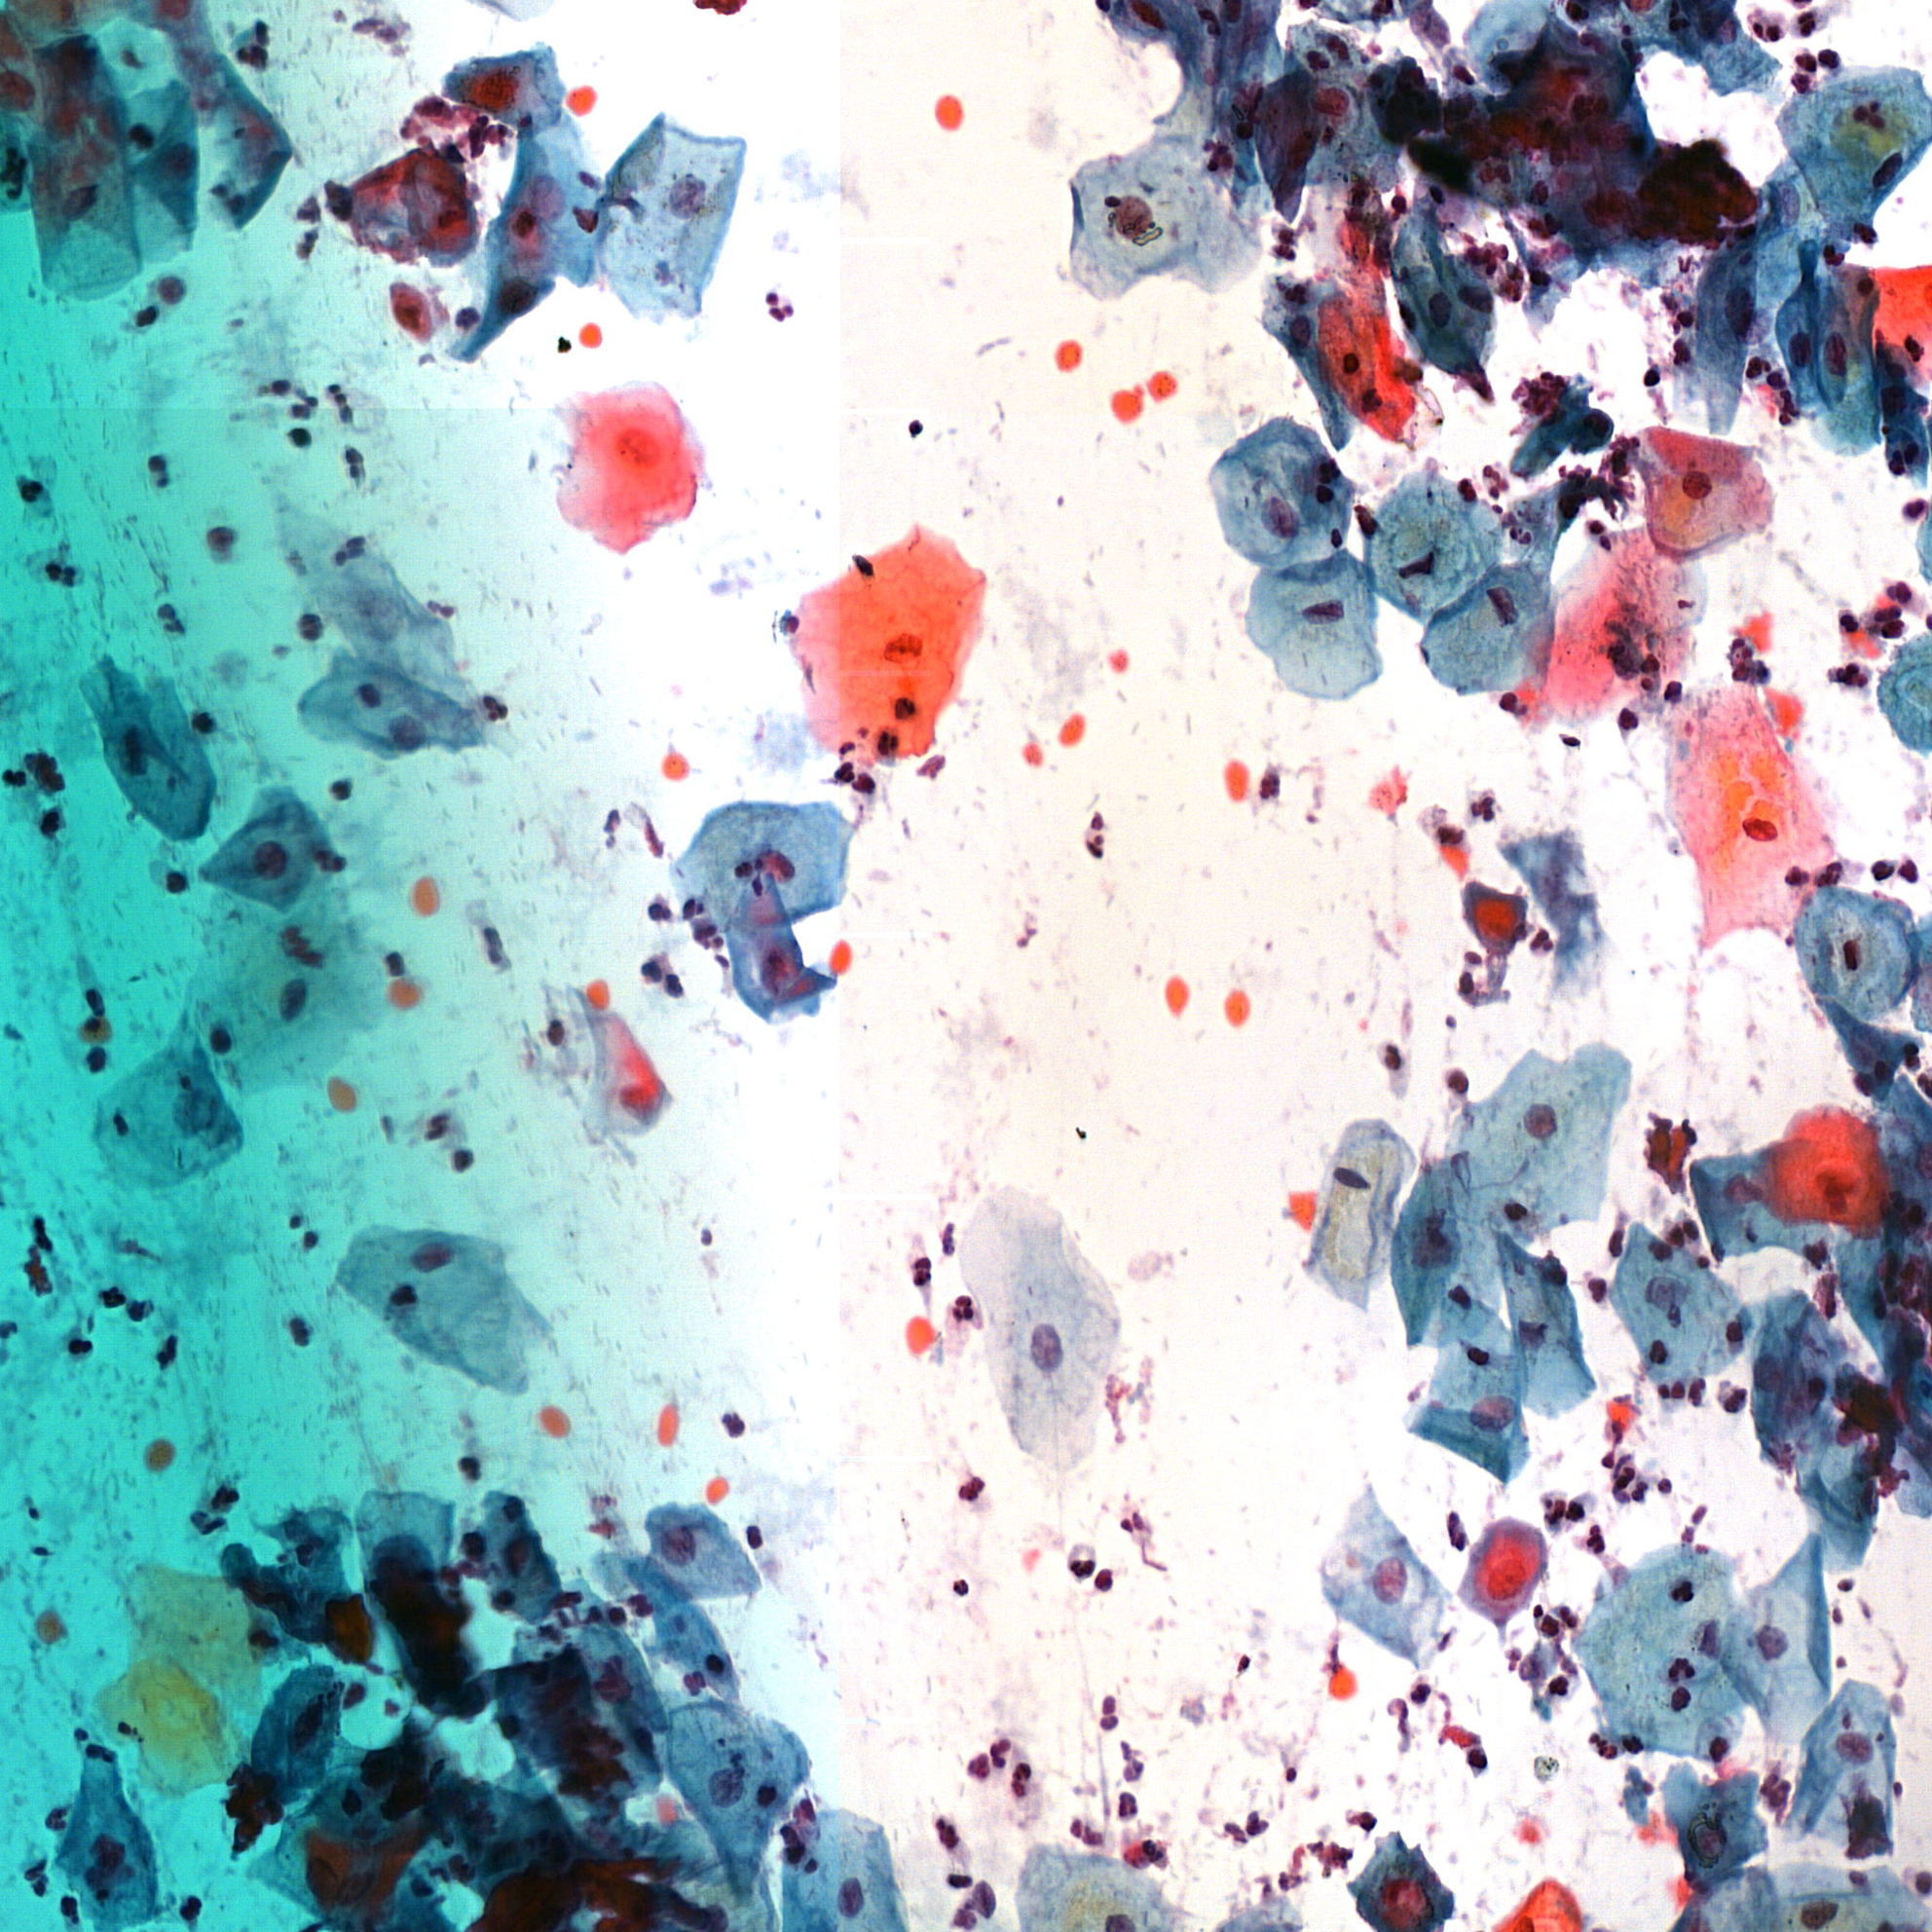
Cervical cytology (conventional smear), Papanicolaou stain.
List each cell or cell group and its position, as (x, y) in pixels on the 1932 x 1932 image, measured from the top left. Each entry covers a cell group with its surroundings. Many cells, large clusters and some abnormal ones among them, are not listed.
1. Normal cells (NILM): (1294, 309)
2. Normal cells (NILM): (1705, 494)
3. Normal cells (NILM): (345, 677)
4. Normal cells (NILM): (764, 905)
5. Normal cells (NILM): (1859, 951)
6. Normal cells (NILM): (1762, 1197)
7. Normal cells (NILM): (1374, 1530)
8. Normal cells (NILM): (696, 1551)
9. Normal cells (NILM): (1704, 1649)
10. Epithelial cell abnormality: (365, 1713)
11. Normal cells (NILM): (728, 1769)